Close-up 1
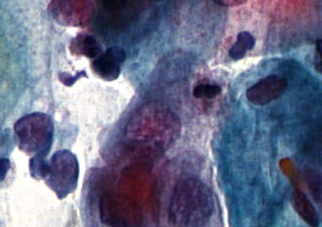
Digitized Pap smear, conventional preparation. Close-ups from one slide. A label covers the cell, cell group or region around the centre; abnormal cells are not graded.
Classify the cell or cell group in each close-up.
Seen here: abnormal epithelial cells.
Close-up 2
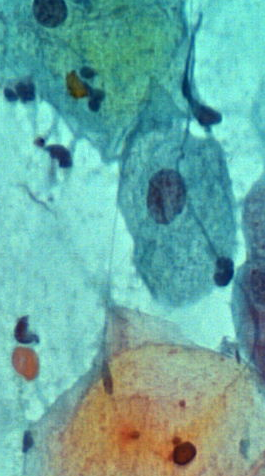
No epithelial abnormality (NILM).
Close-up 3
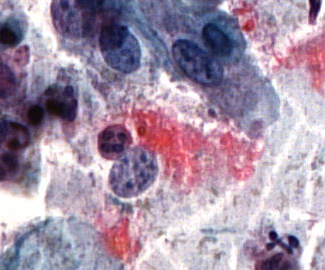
Classified as abnormal epithelial cells.
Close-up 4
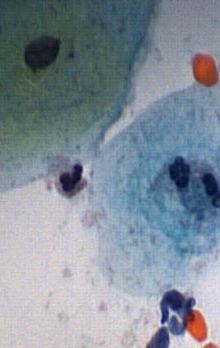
Interpretation: no epithelial abnormality (NILM).
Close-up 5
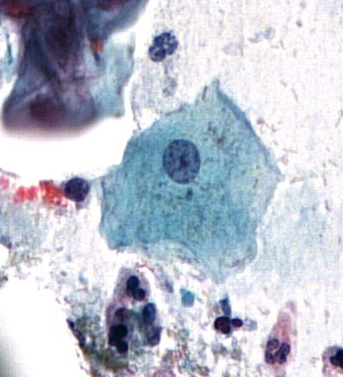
Classified as no epithelial abnormality (NILM).